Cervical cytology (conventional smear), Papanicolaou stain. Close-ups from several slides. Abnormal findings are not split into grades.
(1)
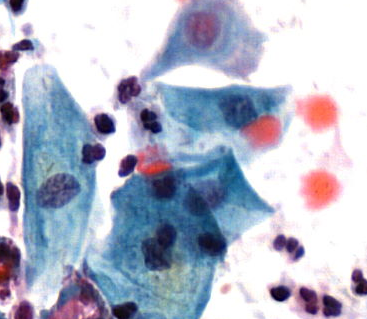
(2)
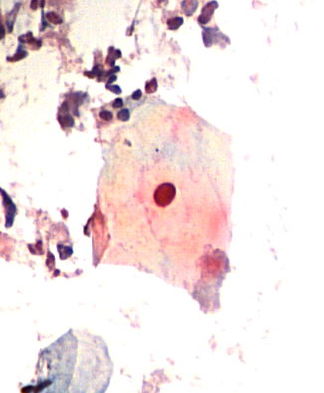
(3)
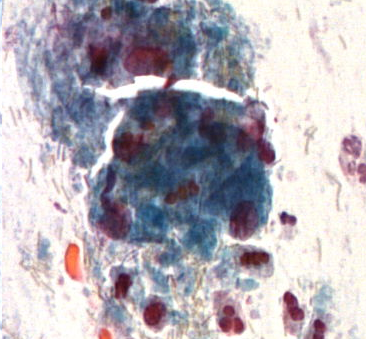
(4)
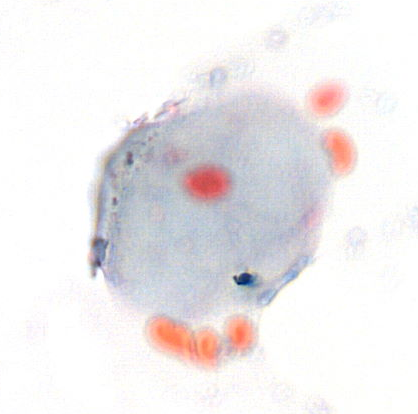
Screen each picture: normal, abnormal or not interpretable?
Image 1: normal, NILM
Image 2: normal, NILM
Image 3: unsuitable for assessment
Image 4: unsuitable for assessment